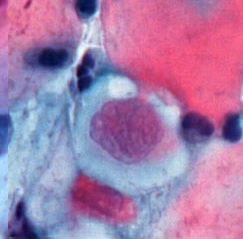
Conventional Pap smear, Papanicolaou stain, scanned with a 20x objective.
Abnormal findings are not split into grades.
Epithelial cell abnormality.